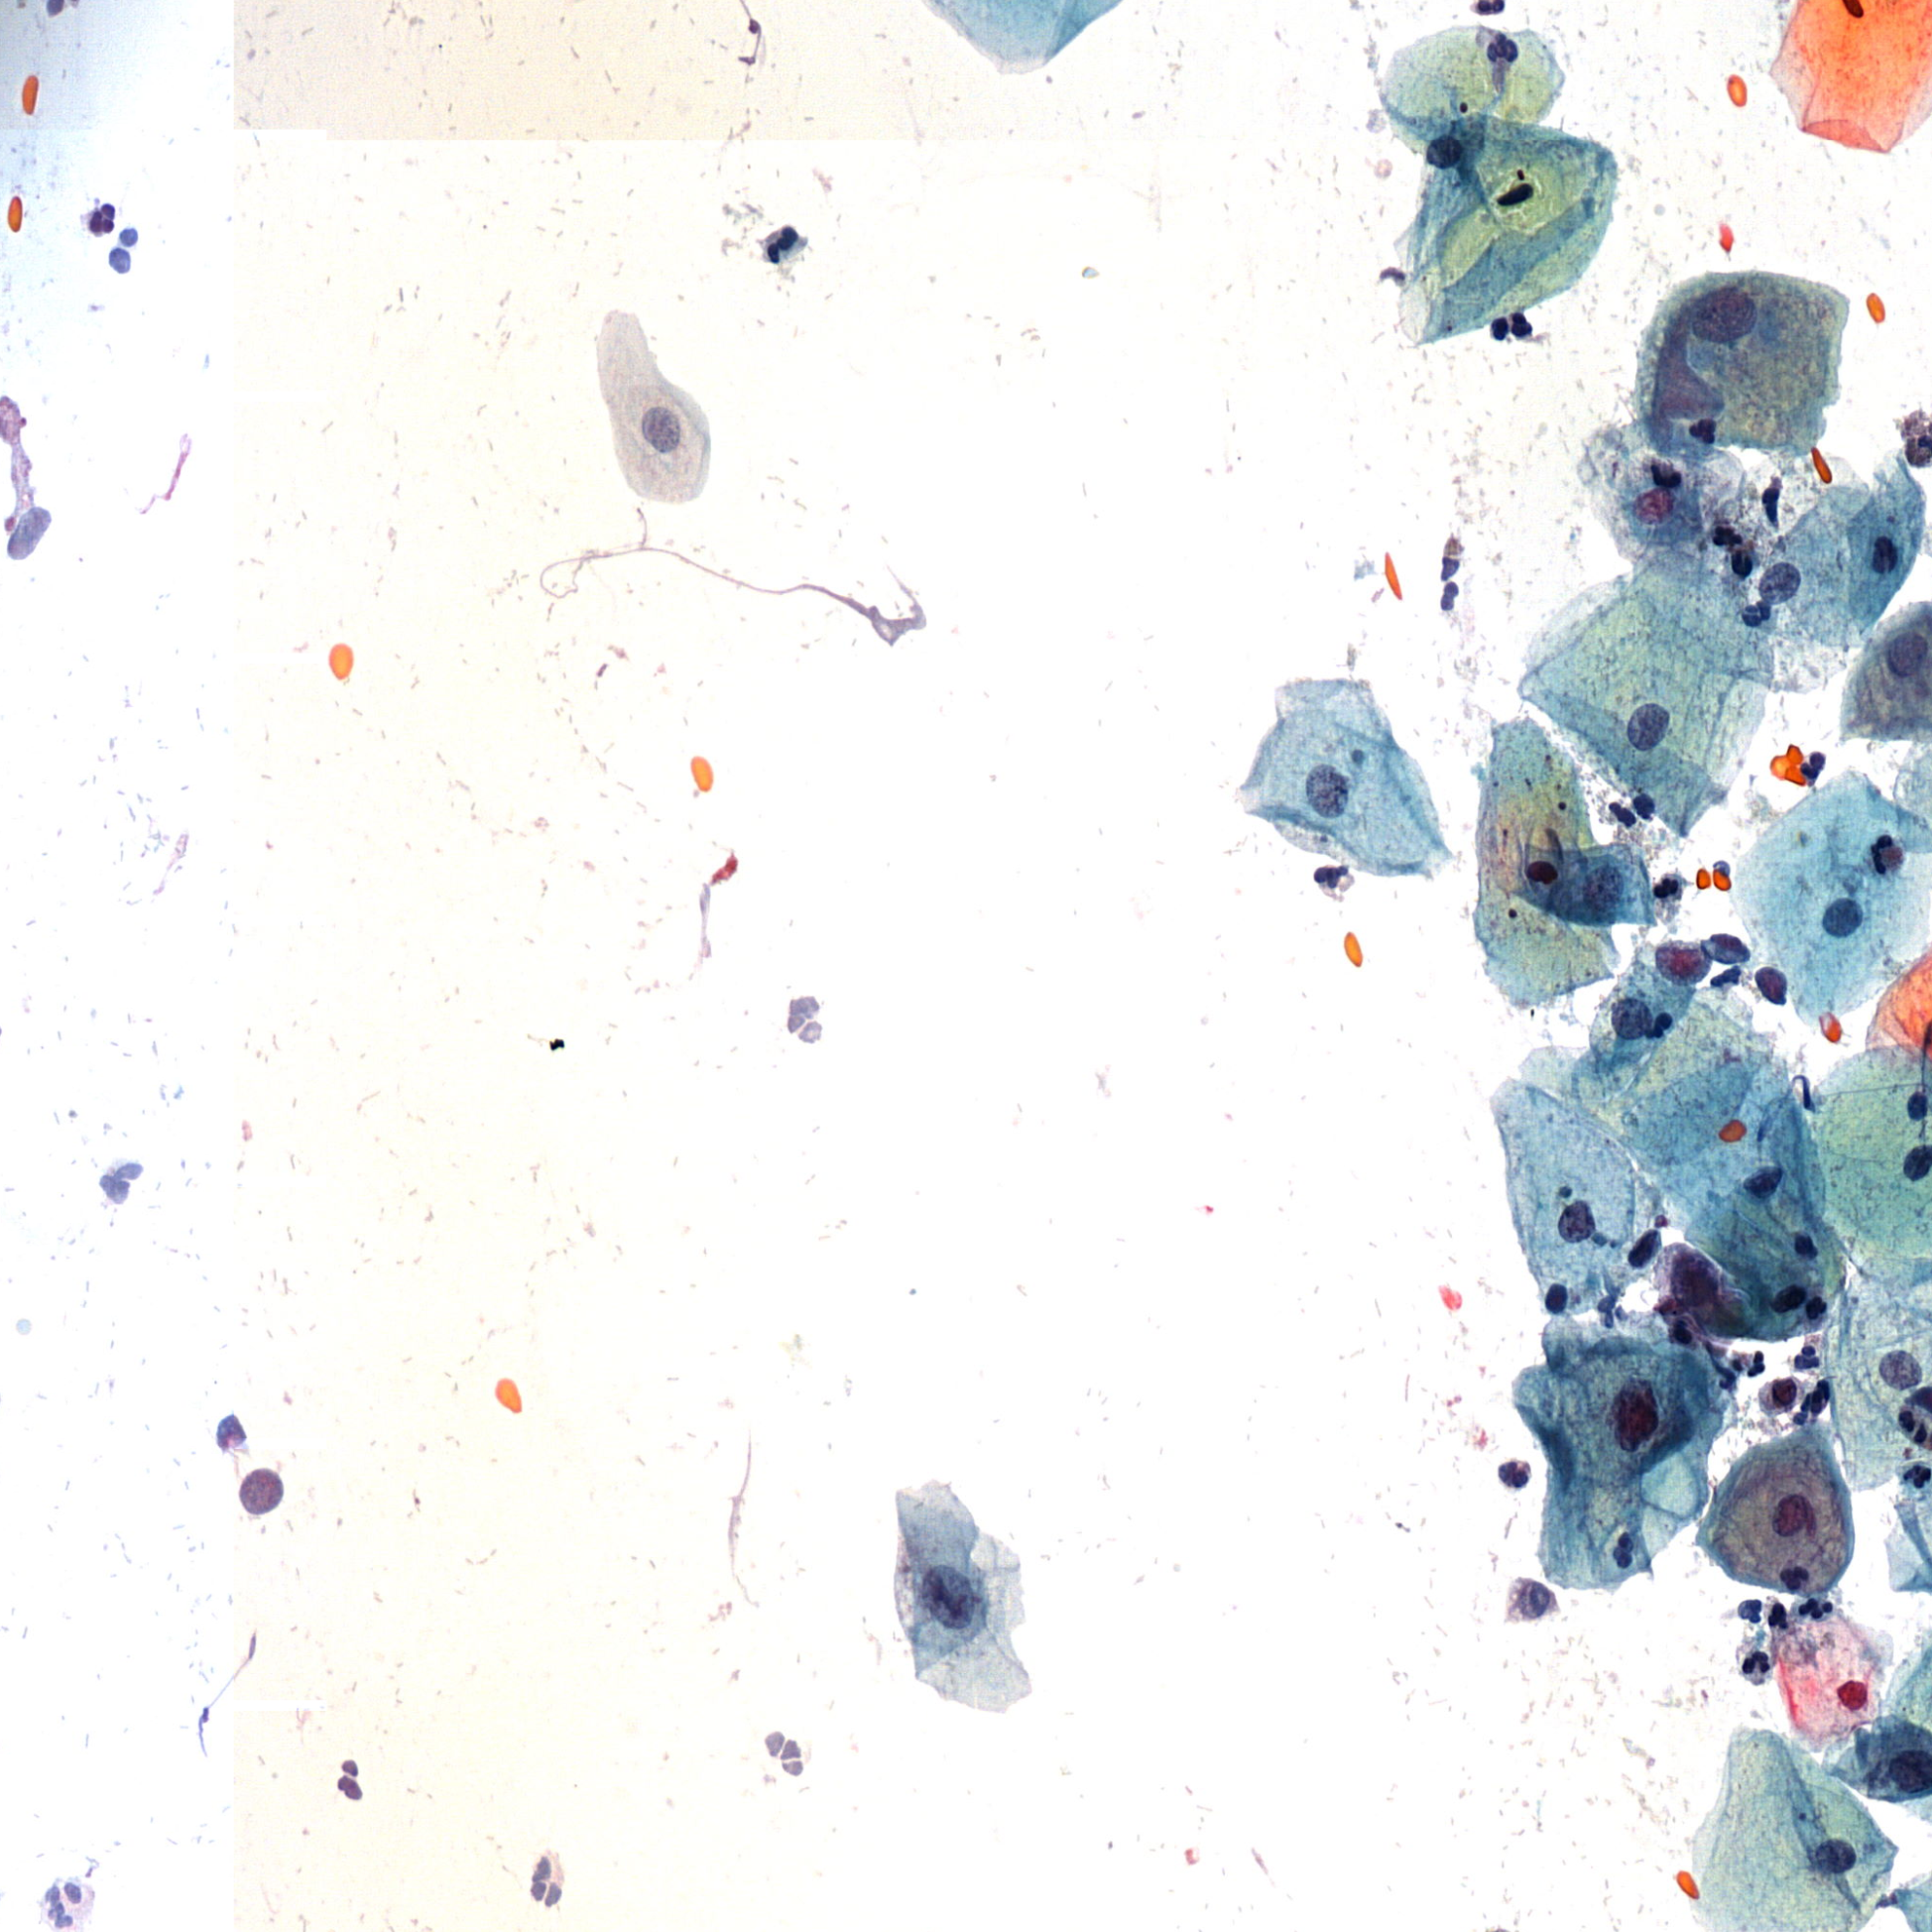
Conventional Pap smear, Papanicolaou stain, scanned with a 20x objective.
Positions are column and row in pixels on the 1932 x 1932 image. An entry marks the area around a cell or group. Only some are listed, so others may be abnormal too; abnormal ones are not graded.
Abnormal cells (epithelial cell abnormality): column 950, row 1579
Normal, NILM: column 1855, row 89; column 1518, row 207; column 1344, row 775